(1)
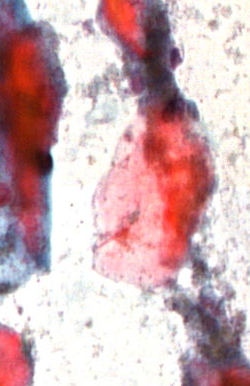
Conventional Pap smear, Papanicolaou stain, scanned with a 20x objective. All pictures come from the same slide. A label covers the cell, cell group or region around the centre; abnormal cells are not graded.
Interpretation: not interpretable.
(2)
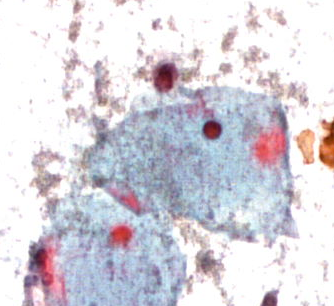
Interpretation: no epithelial abnormality (NILM).
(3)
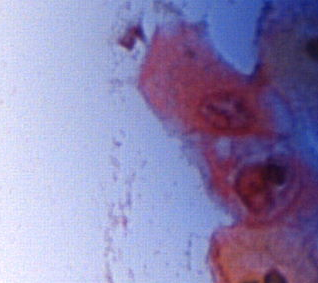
Classified as epithelial cell abnormality.
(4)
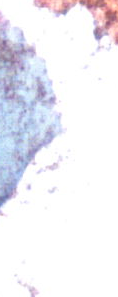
Classified as not interpretable.